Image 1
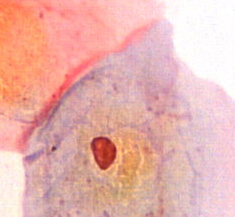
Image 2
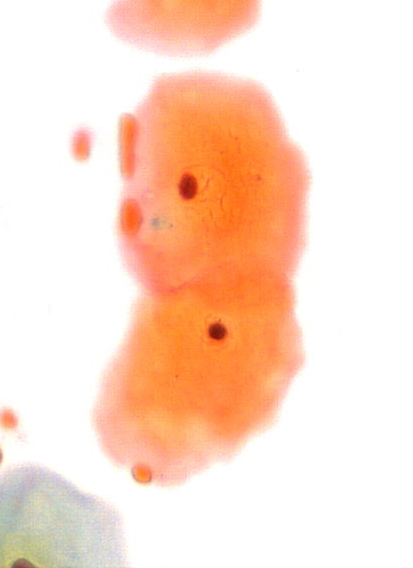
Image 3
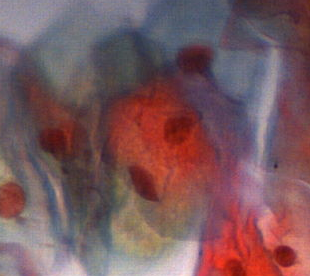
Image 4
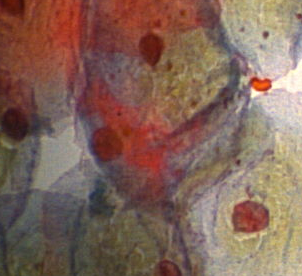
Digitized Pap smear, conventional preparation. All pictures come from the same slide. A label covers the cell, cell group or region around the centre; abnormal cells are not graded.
Image 1: normal cells (NILM)
Image 2: normal cells (NILM)
Image 3: normal cells (NILM)
Image 4: normal cells (NILM)